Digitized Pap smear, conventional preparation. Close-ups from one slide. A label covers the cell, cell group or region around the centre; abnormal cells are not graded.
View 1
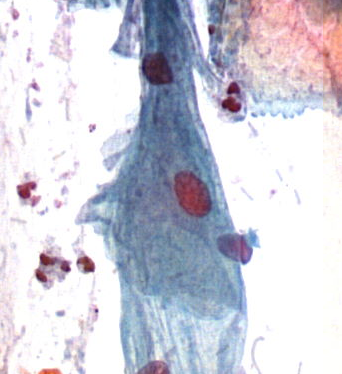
Classified as normal cells (NILM).
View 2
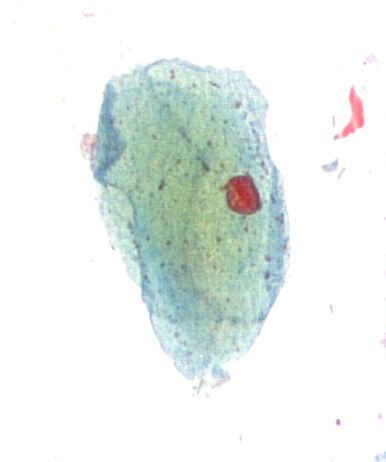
Read as normal cells (NILM).
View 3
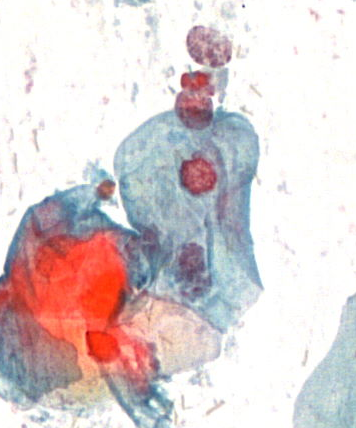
Classified as normal cells (NILM).
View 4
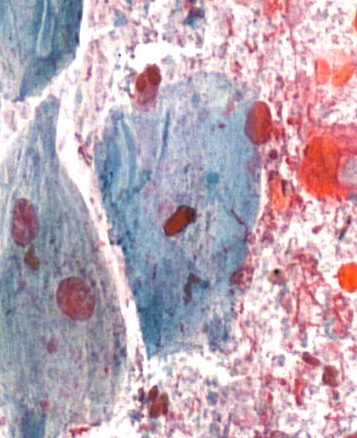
Classified as normal cells (NILM).
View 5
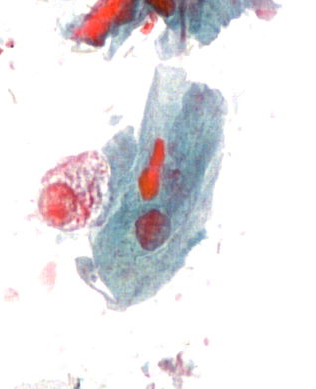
Interpretation: normal cells (NILM).